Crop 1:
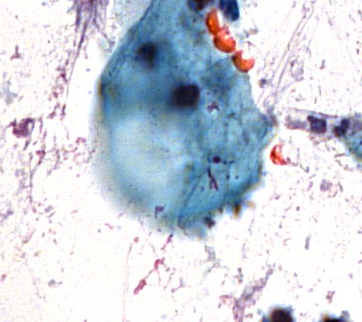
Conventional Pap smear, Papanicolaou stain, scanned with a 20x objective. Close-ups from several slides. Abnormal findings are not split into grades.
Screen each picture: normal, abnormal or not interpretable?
Classified as unsuitable for assessment.
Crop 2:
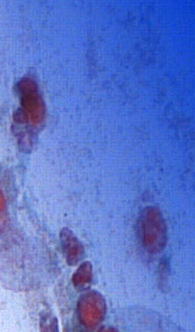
Seen here: unsuitable for assessment.
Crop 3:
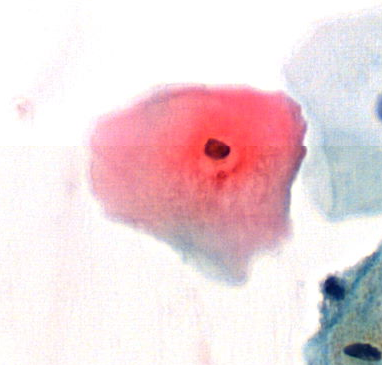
Interpretation: normal cells (NILM).
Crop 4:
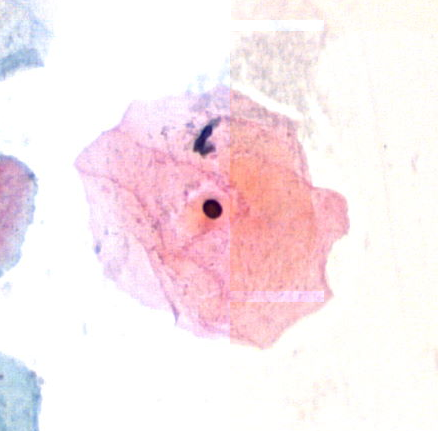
Seen here: normal cells (NILM).
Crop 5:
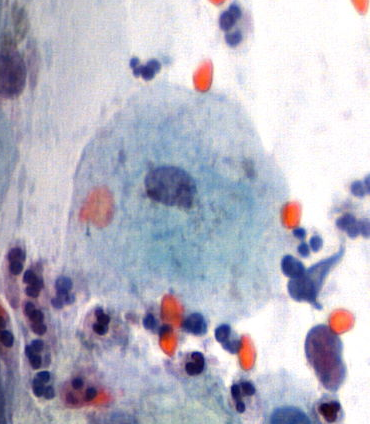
Read as normal cells (NILM).
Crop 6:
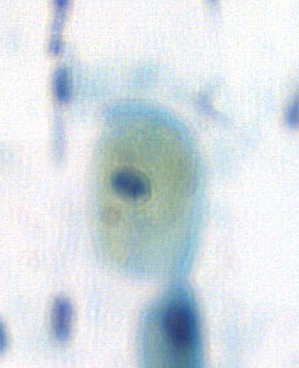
Interpretation: unsuitable for assessment.